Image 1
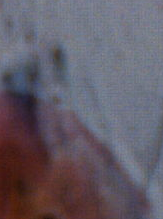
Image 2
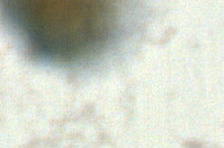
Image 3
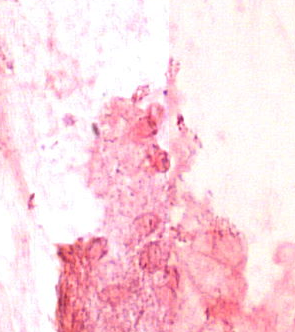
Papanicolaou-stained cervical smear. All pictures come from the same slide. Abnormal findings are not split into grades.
Image 1: unsuitable for assessment
Image 2: unsuitable for assessment
Image 3: unsuitable for assessment